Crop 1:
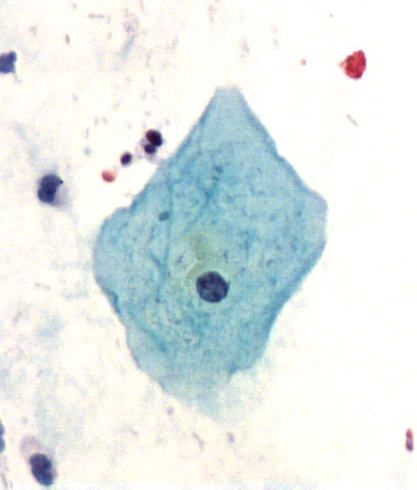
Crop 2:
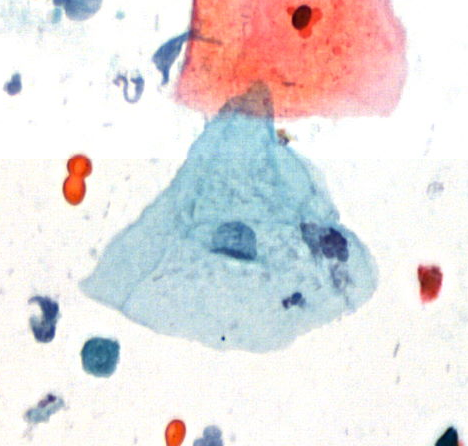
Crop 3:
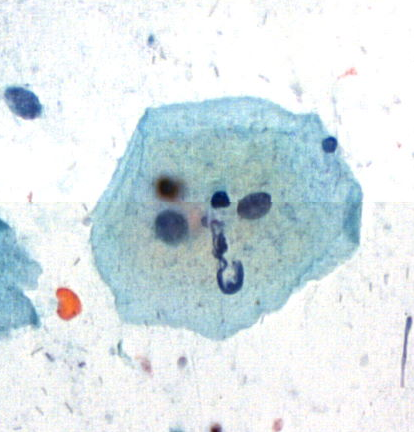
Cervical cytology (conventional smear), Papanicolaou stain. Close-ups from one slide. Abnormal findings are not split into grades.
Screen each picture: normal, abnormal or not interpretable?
Crop 1: no epithelial abnormality (NILM)
Crop 2: no epithelial abnormality (NILM)
Crop 3: no epithelial abnormality (NILM)